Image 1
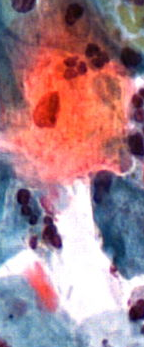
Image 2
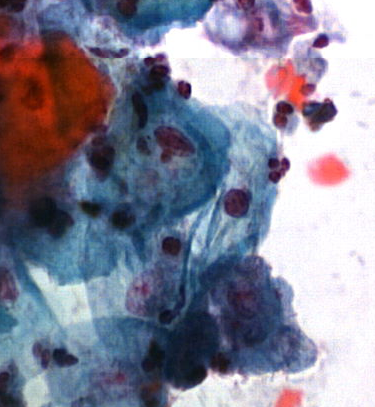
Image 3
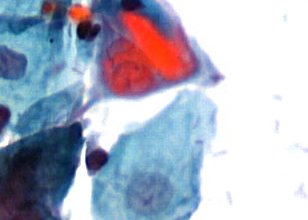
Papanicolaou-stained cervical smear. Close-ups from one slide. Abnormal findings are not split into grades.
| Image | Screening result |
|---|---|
| 1 | negative for intraepithelial lesion or malignancy (NILM) |
| 2 | epithelial cell abnormality |
| 3 | negative for intraepithelial lesion or malignancy (NILM) |